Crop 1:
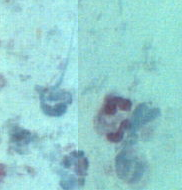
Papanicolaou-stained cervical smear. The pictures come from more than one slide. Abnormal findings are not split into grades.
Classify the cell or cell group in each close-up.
Seen here: unsuitable for assessment.
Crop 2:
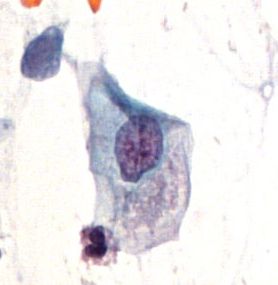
Read as abnormal cells (epithelial cell abnormality).